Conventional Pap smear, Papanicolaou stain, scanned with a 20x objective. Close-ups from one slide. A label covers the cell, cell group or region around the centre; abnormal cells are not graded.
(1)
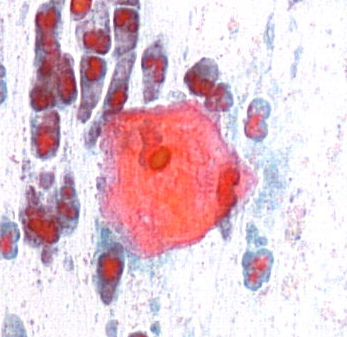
Read as negative for intraepithelial lesion or malignancy (NILM).
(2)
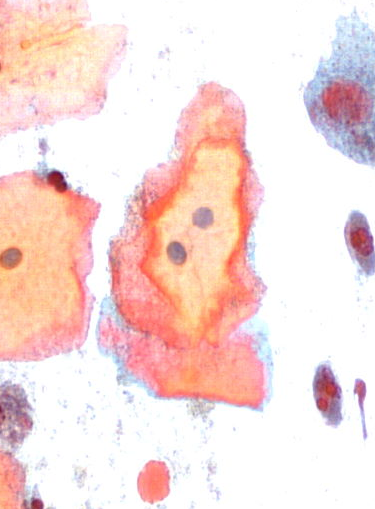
Interpretation: negative for intraepithelial lesion or malignancy (NILM).
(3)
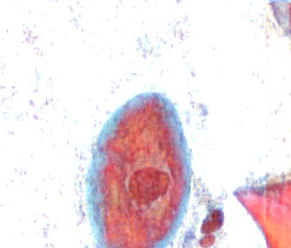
Negative for intraepithelial lesion or malignancy (NILM).
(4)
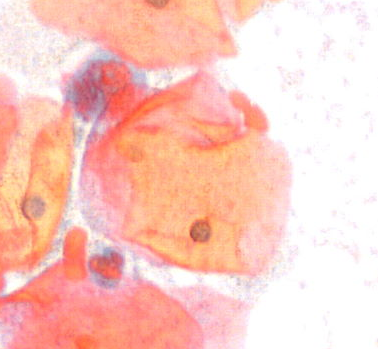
Seen here: negative for intraepithelial lesion or malignancy (NILM).